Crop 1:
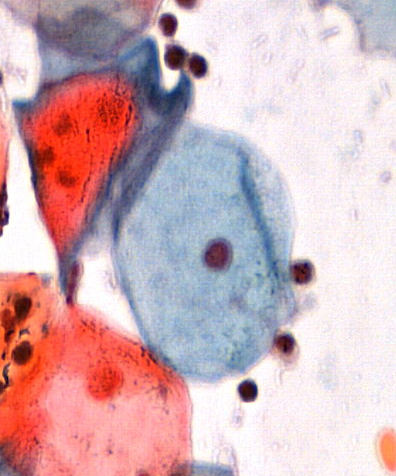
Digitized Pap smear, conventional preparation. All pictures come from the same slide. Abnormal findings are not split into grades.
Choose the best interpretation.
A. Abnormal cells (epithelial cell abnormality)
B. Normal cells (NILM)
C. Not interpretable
B. Normal cells (NILM)
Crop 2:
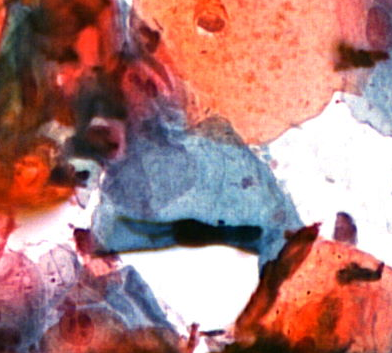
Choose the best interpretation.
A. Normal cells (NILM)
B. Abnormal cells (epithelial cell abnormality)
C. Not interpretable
C. Not interpretable